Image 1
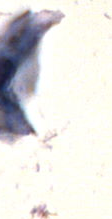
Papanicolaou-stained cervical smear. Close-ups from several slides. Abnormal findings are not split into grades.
Screening result: unsuitable for assessment
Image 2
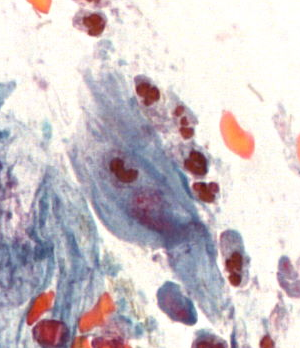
Screening result: normal, NILM
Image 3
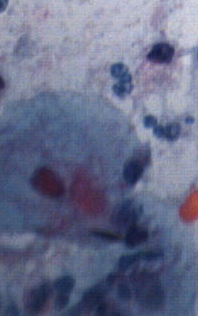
Screening result: normal, NILM
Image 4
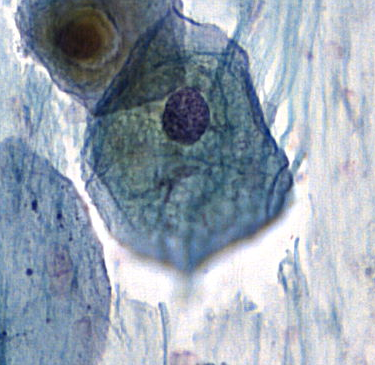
Screening result: abnormal epithelial cells
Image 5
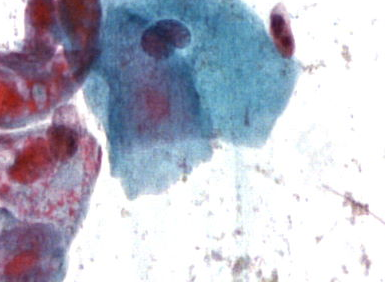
Screening result: unsuitable for assessment